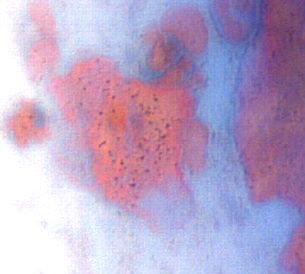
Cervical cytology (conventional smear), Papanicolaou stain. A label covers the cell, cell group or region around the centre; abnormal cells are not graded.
Seen here: not suitable for evaluation.